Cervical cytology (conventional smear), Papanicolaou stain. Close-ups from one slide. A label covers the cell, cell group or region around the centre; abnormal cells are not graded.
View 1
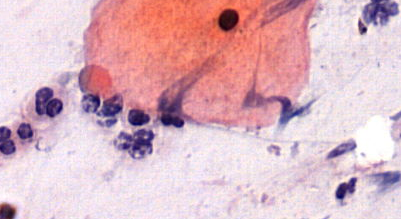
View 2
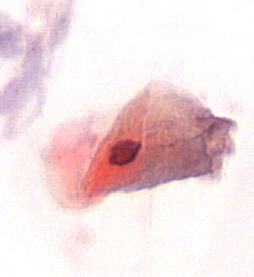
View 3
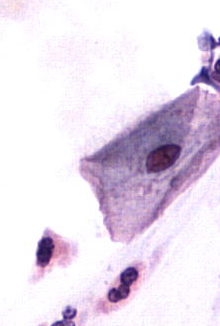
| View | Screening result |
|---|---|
| 1 | no epithelial abnormality (NILM) |
| 2 | no epithelial abnormality (NILM) |
| 3 | no epithelial abnormality (NILM) |